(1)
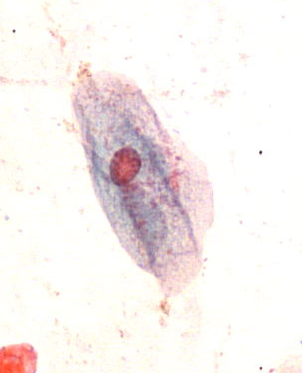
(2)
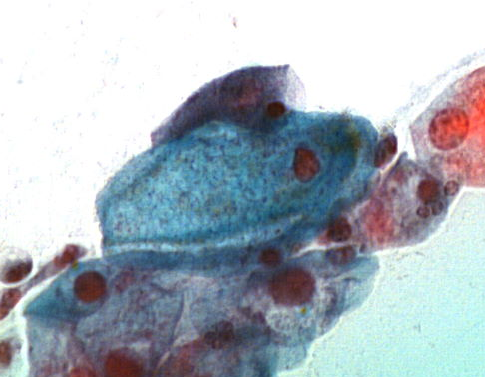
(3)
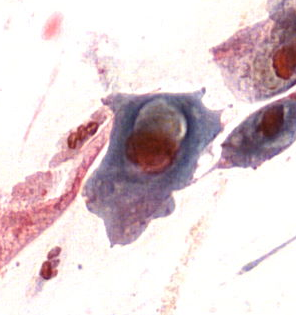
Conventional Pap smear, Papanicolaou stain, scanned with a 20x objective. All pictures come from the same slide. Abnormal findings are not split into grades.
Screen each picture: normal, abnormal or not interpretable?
Image 1: normal, NILM
Image 2: normal, NILM
Image 3: epithelial cell abnormality